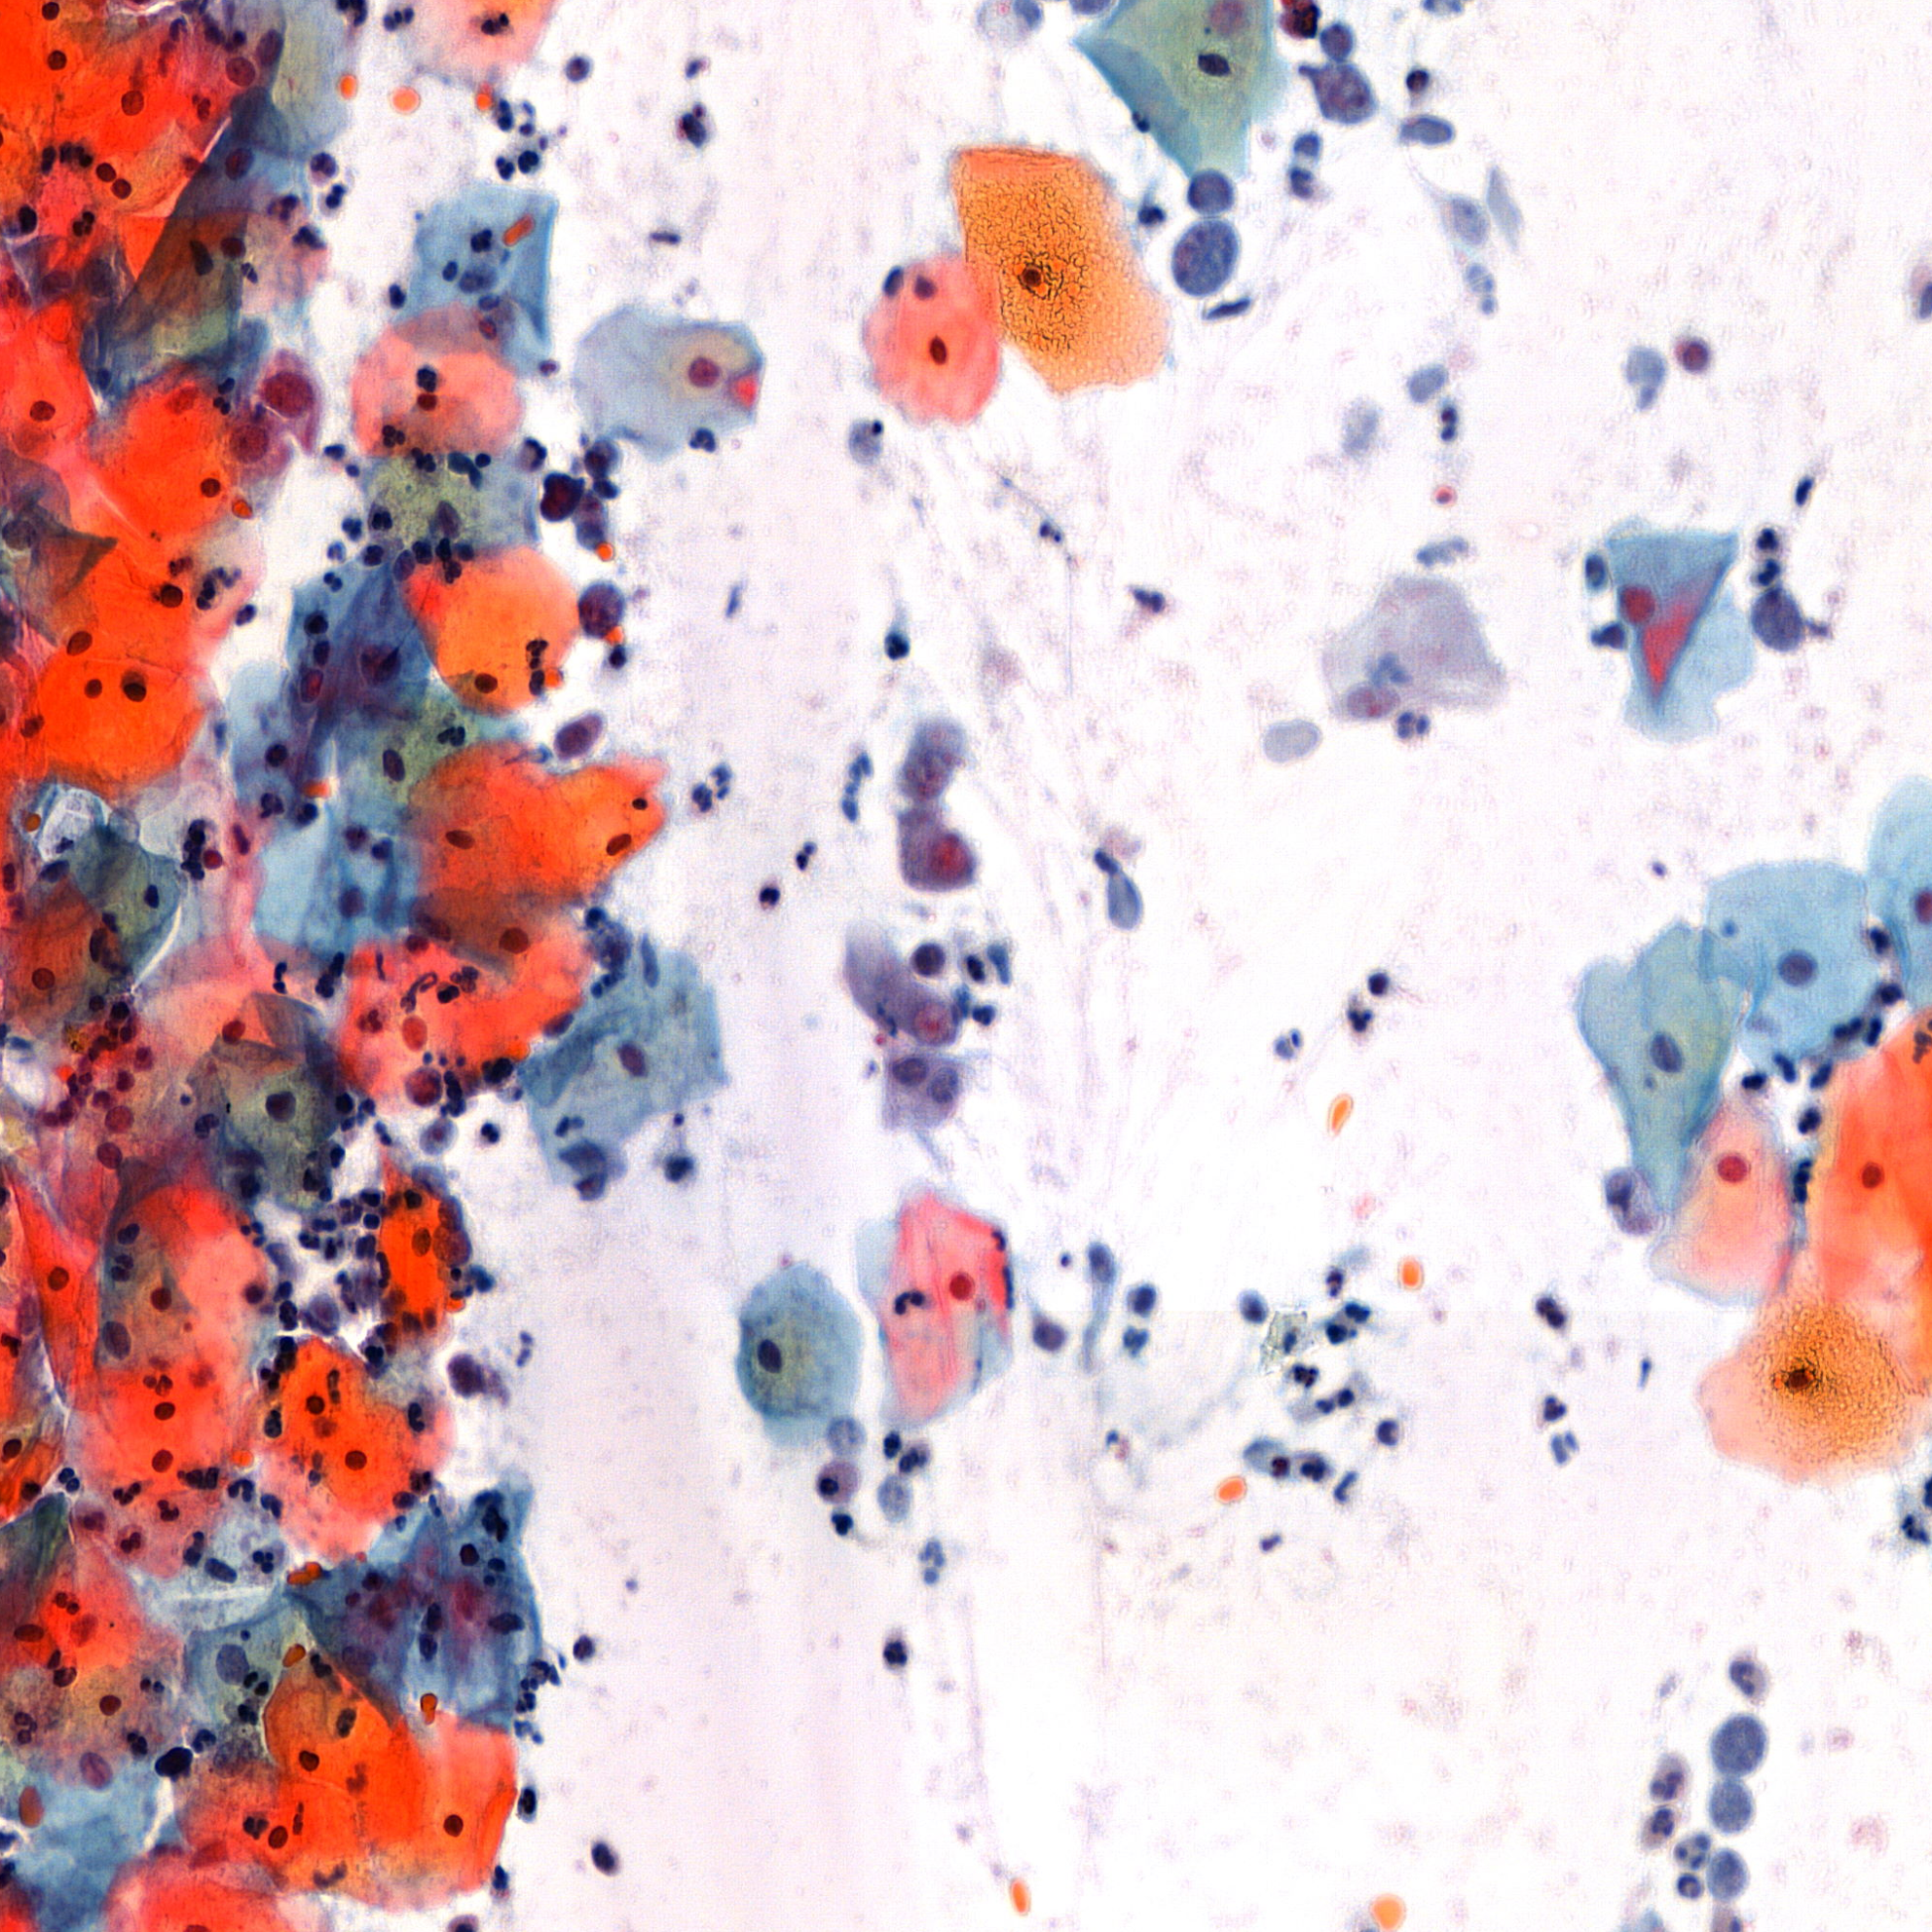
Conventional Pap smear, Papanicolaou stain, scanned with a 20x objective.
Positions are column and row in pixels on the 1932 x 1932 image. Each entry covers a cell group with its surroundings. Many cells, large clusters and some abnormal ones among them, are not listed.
1. Not interpretable: column 1182, row 106
2. Normal cells (NILM): column 669, row 379
3. Normal cells (NILM): column 48, row 550
4. Normal cells (NILM): column 83, row 854
5. Normal cells (NILM): column 451, row 1630
6. Normal cells (NILM): column 98, row 1741